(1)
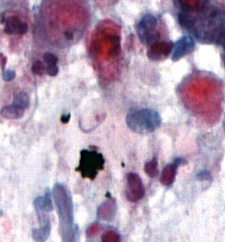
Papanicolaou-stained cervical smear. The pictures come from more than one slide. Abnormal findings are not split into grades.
Screening result: not interpretable
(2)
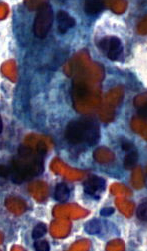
Screening result: not interpretable
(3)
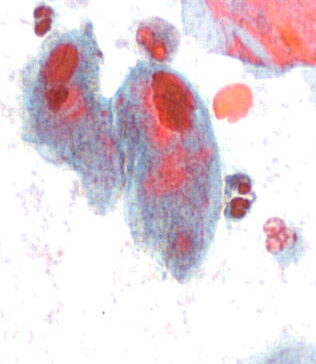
Screening result: not interpretable
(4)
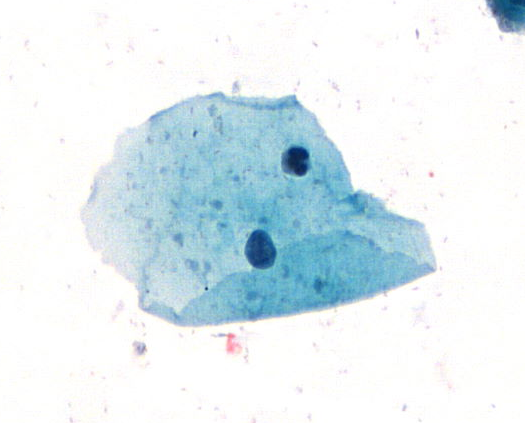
Screening result: normal cells (NILM)